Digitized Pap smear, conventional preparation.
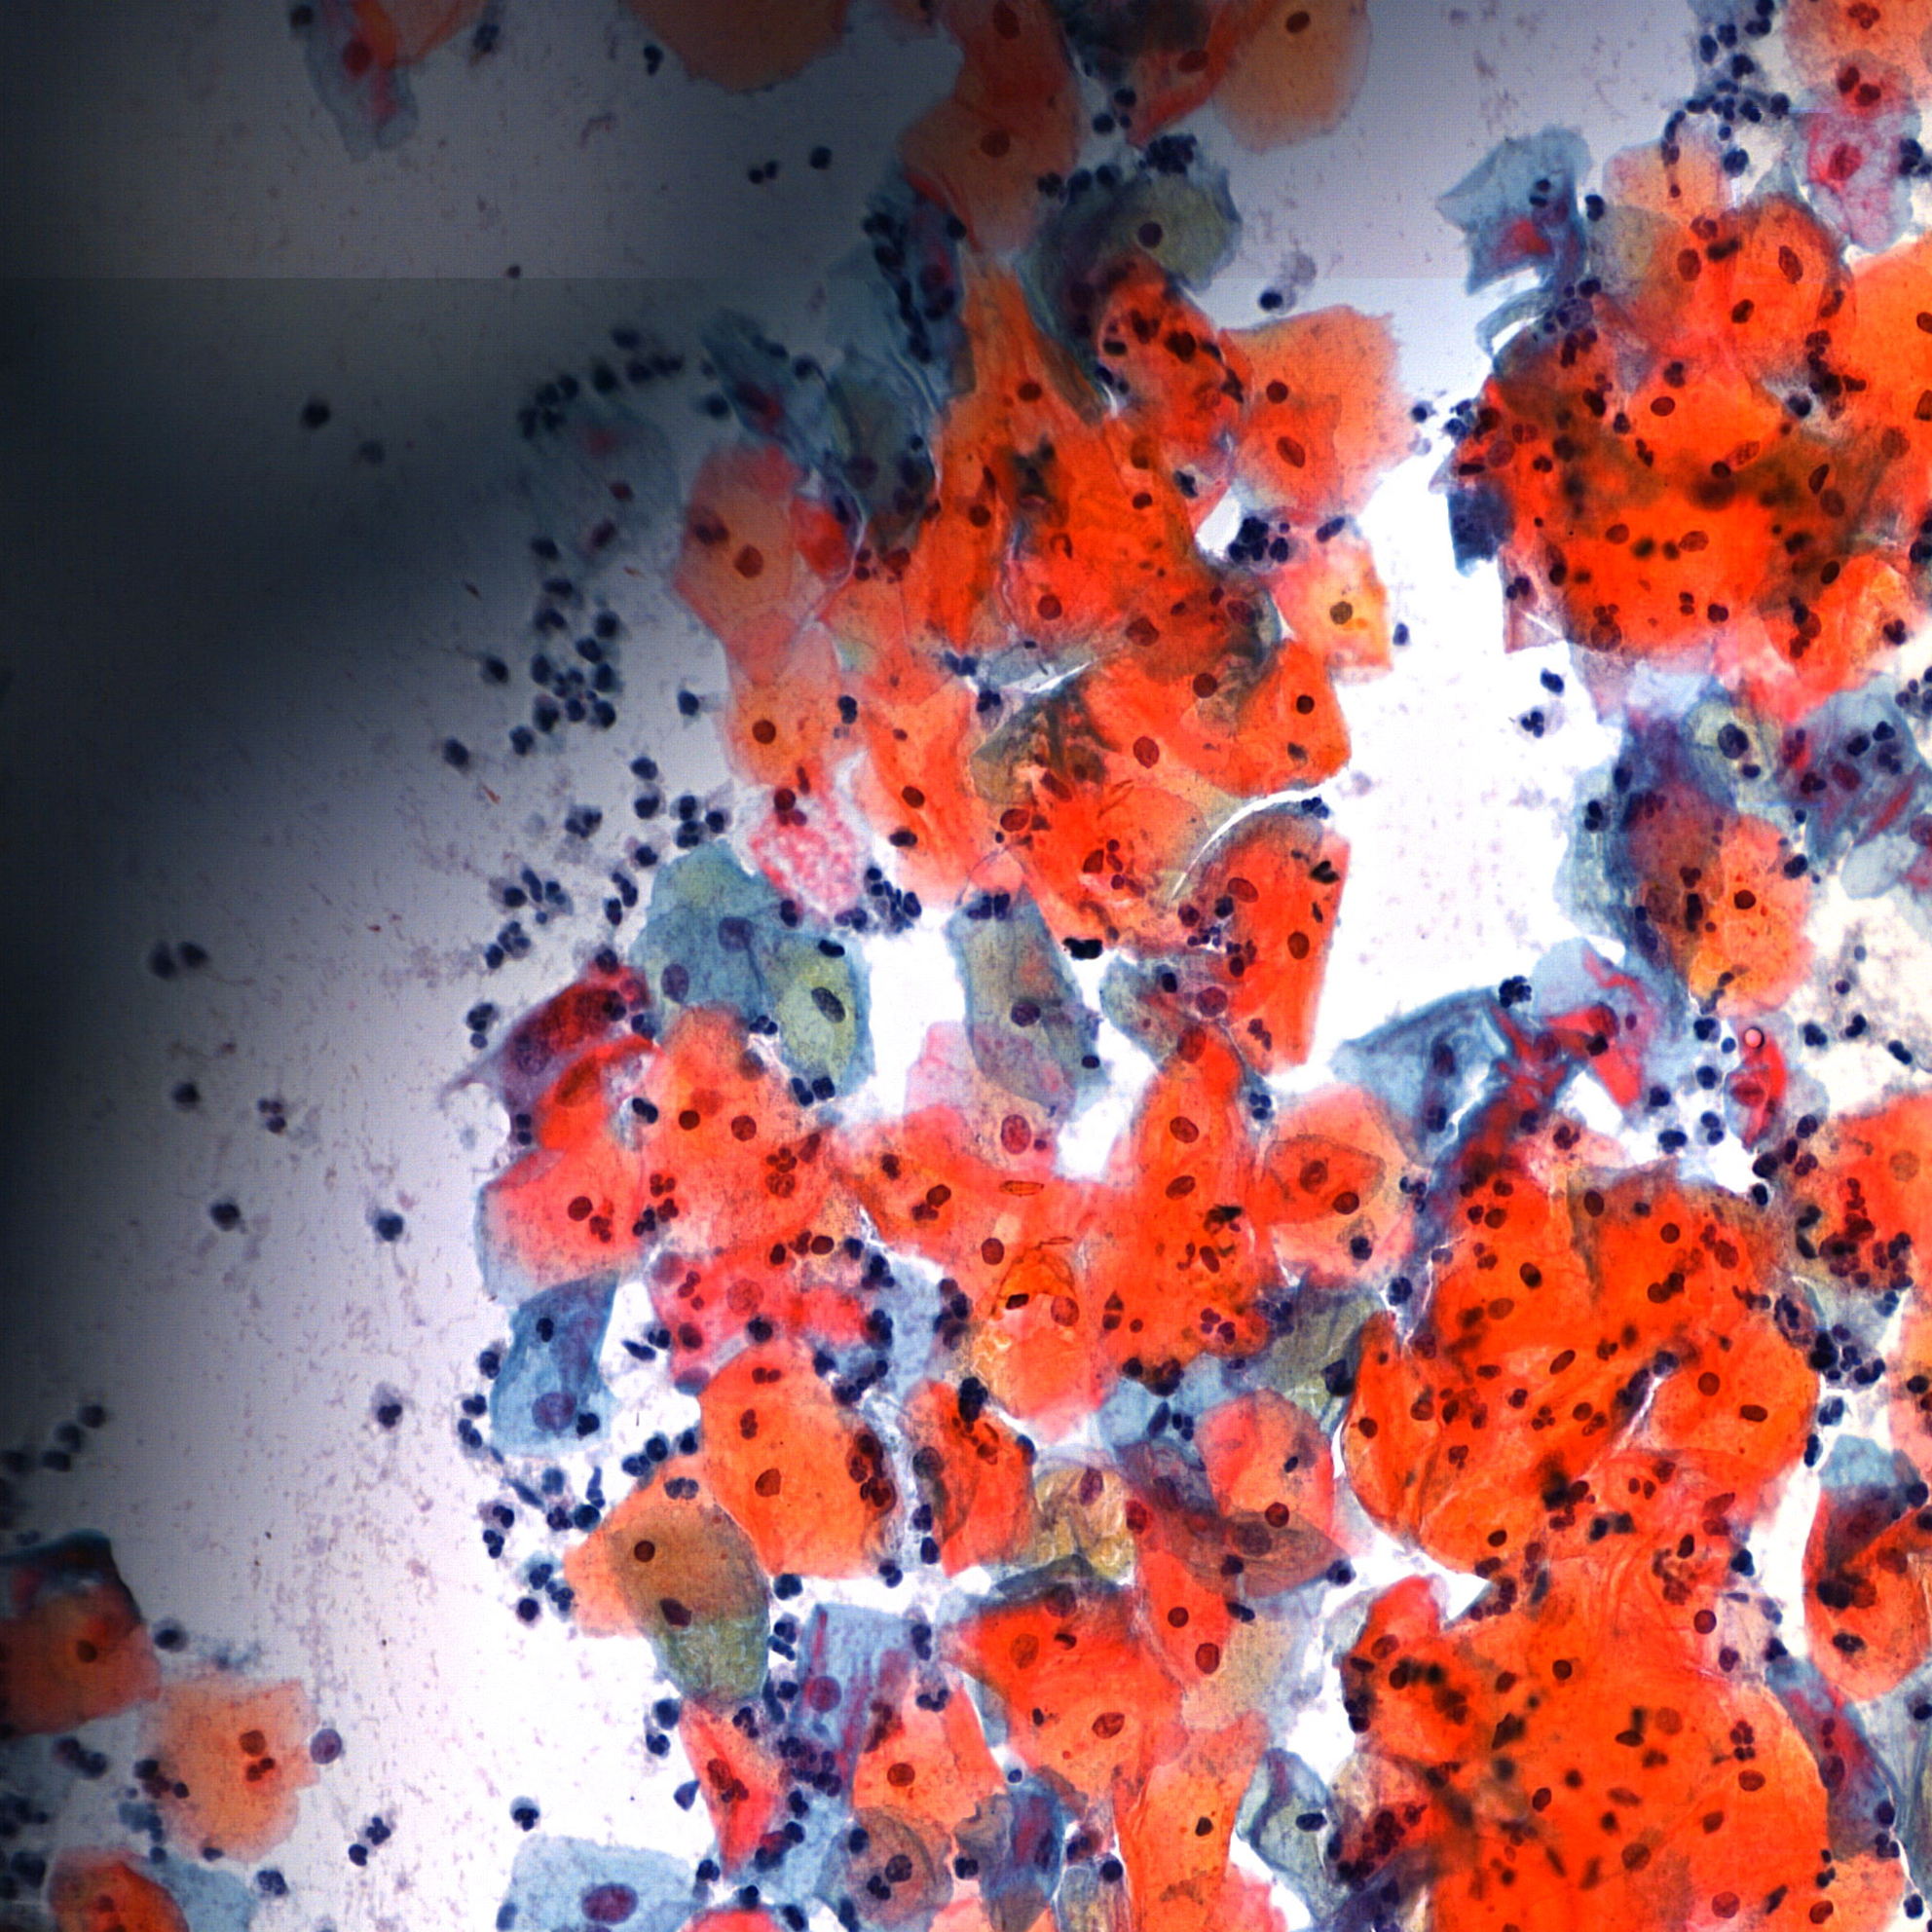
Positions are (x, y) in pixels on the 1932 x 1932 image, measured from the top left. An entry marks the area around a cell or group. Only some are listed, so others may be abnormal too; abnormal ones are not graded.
Normal, NILM: (760, 970); (1009, 1013); (1338, 1301); (686, 1586)